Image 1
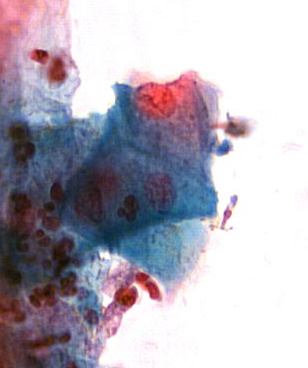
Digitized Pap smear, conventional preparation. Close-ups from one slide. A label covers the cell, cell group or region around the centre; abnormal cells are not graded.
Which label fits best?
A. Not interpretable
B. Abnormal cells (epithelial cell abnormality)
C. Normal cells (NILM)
C. Normal cells (NILM)
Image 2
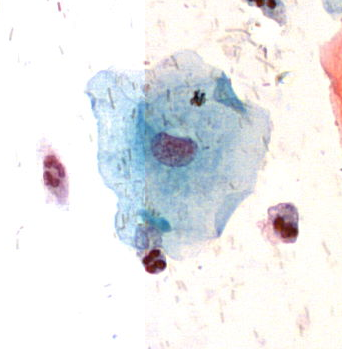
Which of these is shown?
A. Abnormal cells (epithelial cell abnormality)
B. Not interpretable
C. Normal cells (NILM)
C. Normal cells (NILM)
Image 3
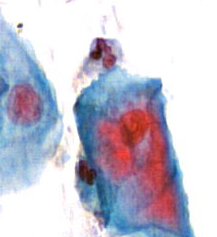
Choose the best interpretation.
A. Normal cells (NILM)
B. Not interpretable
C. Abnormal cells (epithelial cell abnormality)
A. Normal cells (NILM)